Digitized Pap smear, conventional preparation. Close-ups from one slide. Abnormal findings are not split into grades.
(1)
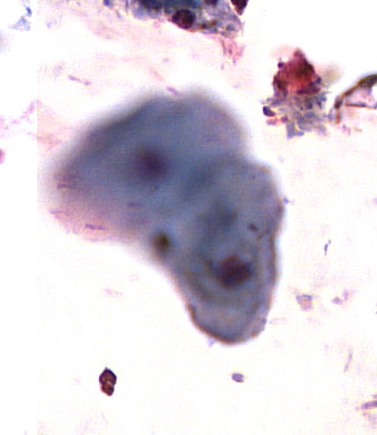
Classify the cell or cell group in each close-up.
Seen here: not interpretable.
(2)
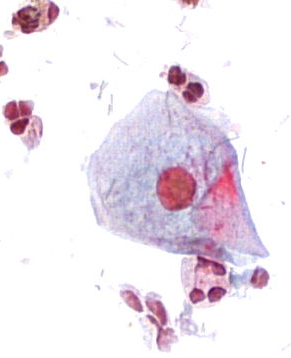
Classified as normal, NILM.
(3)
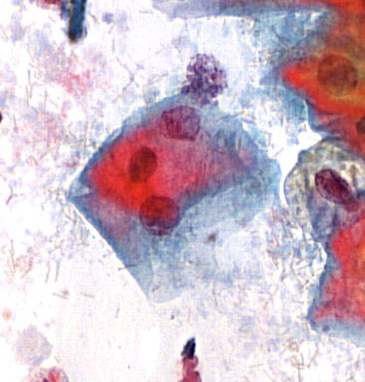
Classified as normal, NILM.
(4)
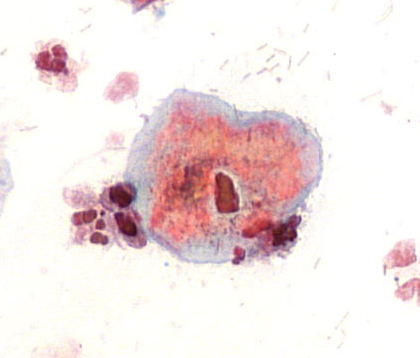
Interpretation: normal, NILM.
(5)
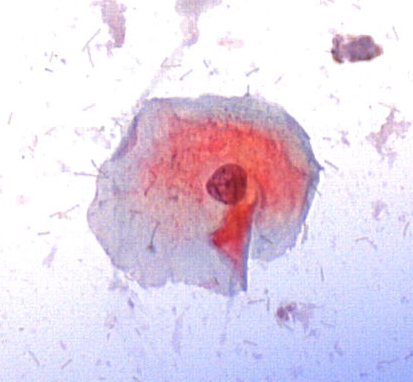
Interpretation: normal, NILM.